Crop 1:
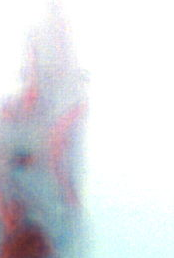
Conventional Pap smear, Papanicolaou stain, scanned with a 20x objective.
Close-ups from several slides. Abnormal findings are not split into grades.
Screening result: unsuitable for assessment
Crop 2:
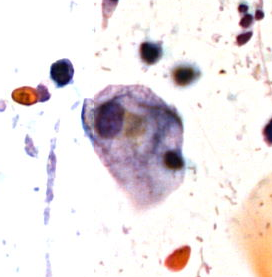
Screening result: negative for intraepithelial lesion or malignancy (NILM)
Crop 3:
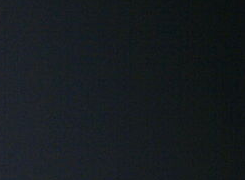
Screening result: unsuitable for assessment